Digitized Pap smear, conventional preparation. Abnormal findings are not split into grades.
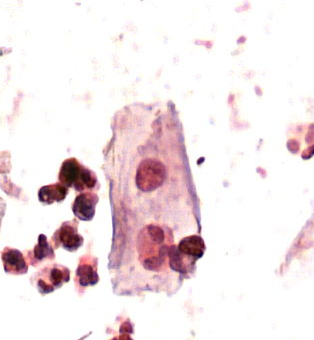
Interpretation: negative for intraepithelial lesion or malignancy (NILM).